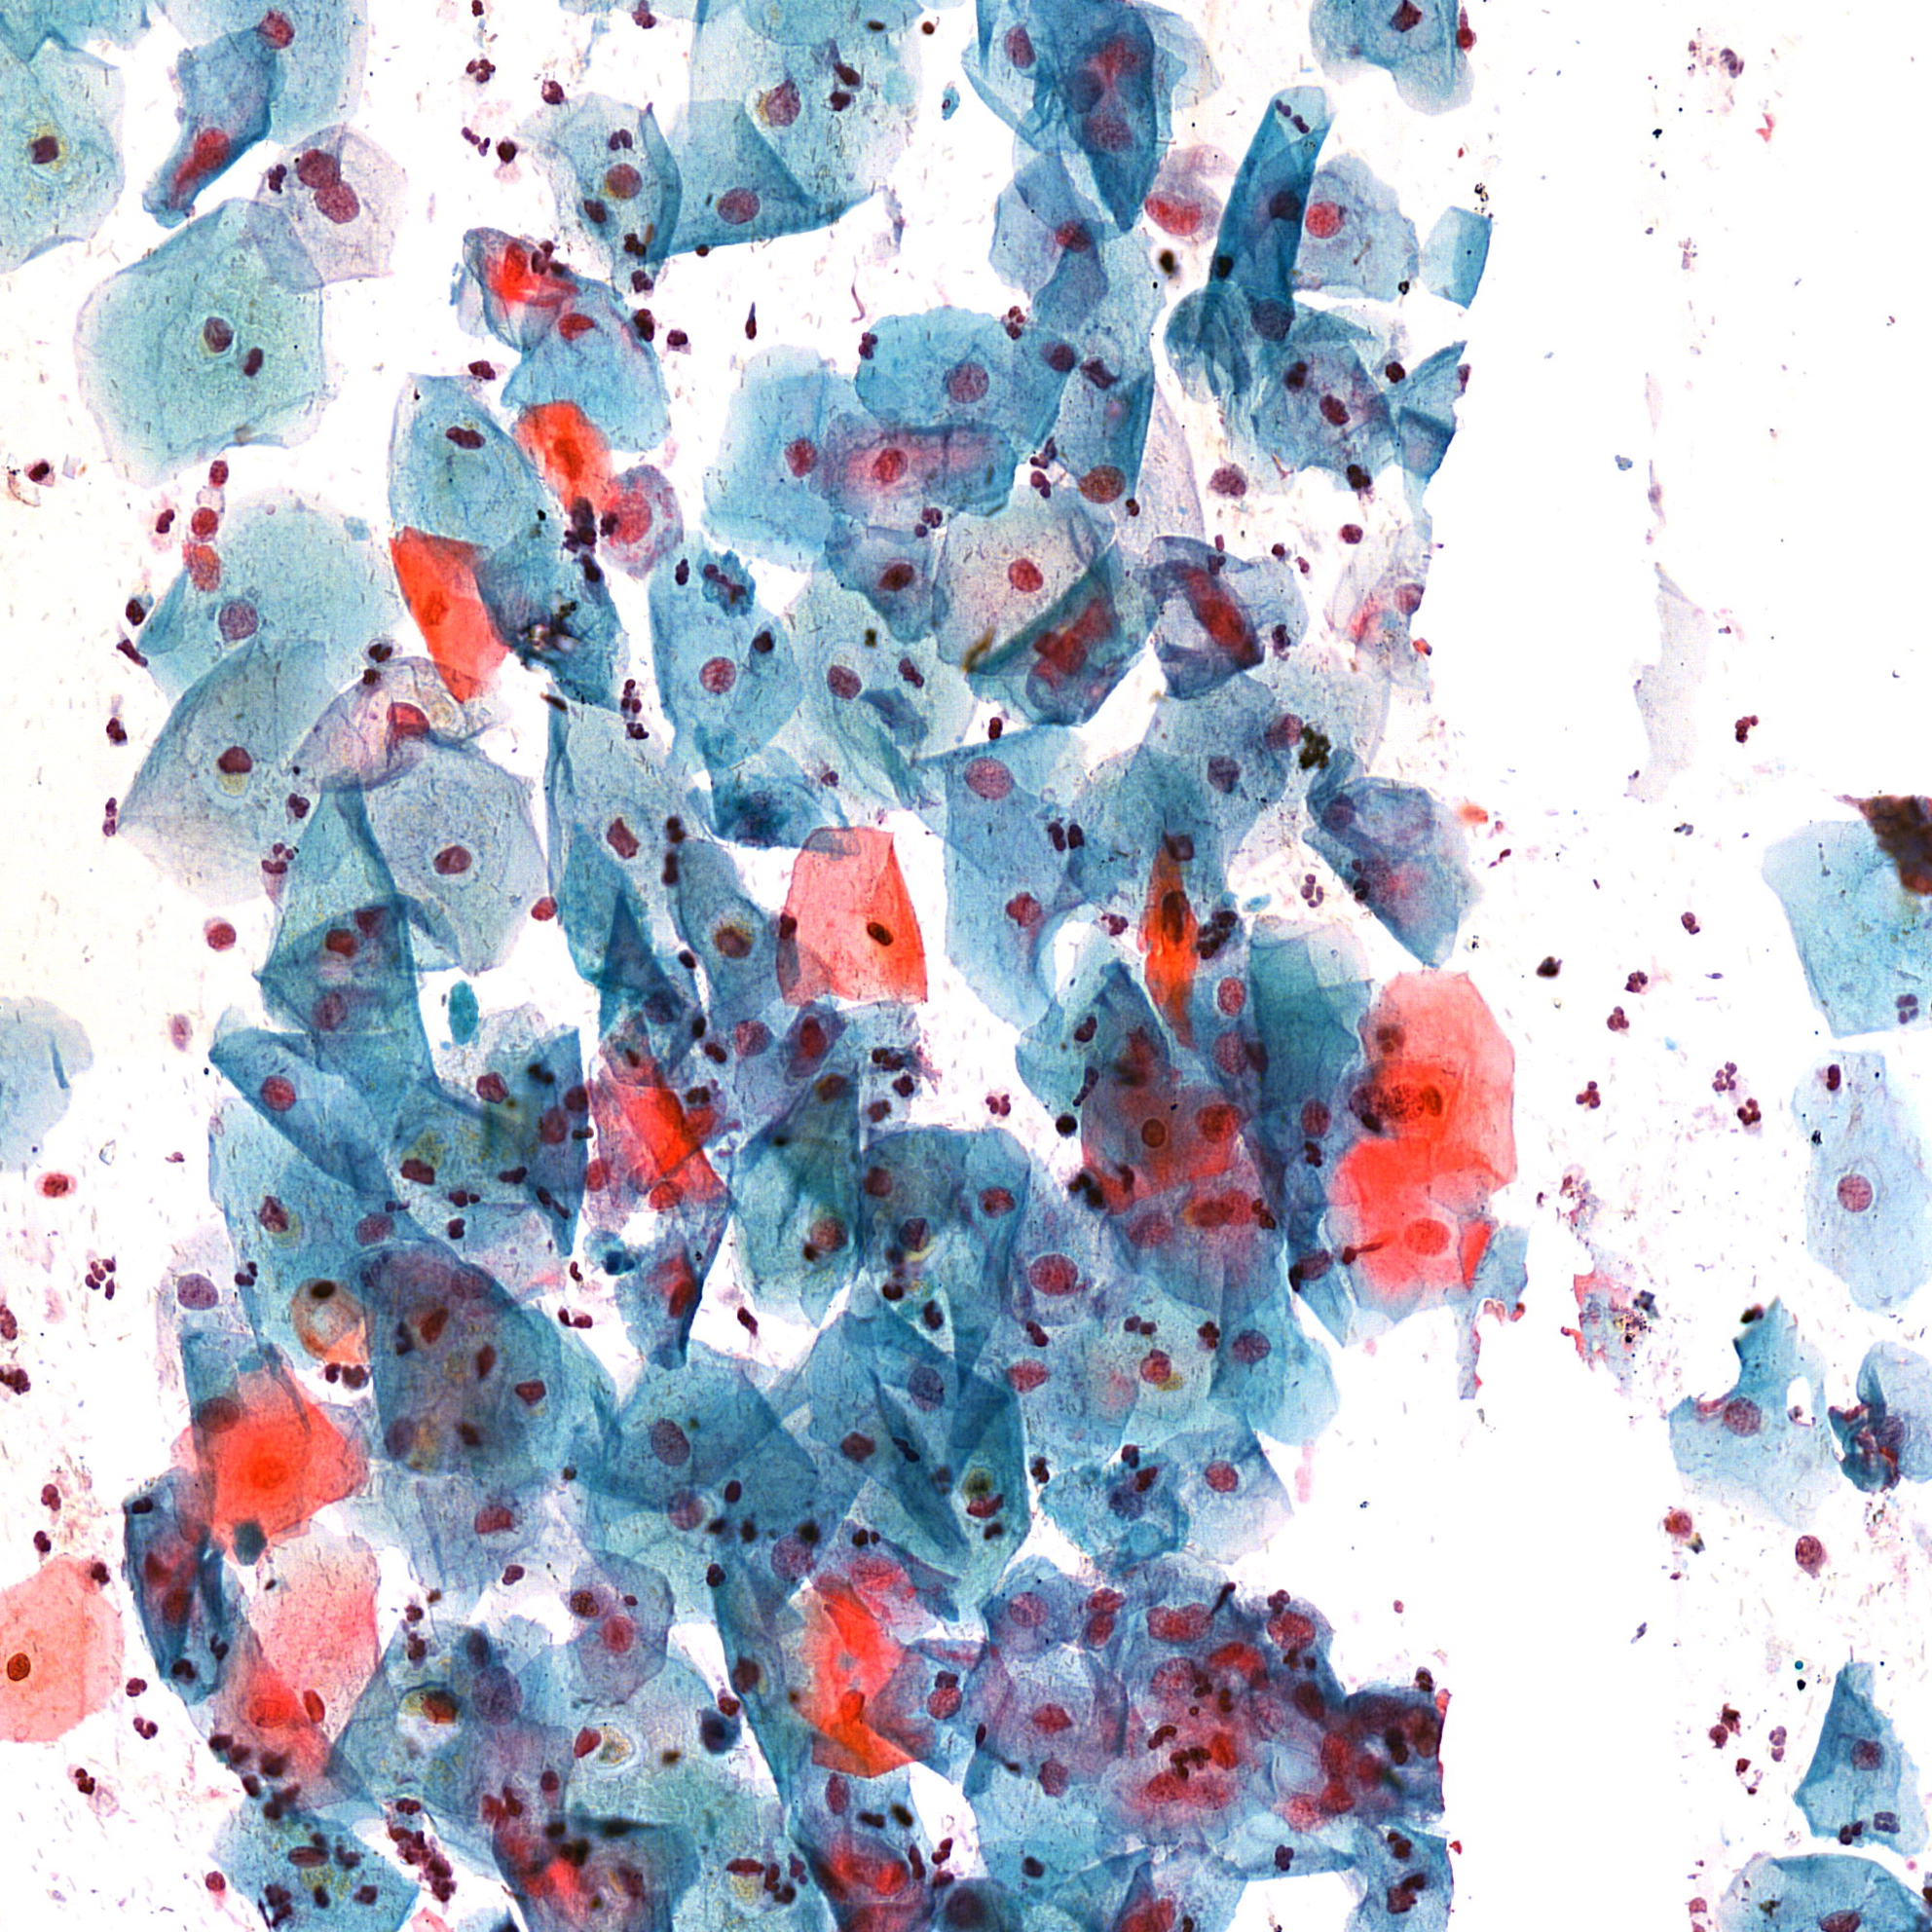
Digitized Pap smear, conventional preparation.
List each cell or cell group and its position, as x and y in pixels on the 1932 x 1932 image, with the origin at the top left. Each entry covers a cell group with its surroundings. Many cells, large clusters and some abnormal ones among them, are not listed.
1. Normal cells (NILM): x=1396, y=53
2. Abnormal epithelial cells: x=263, y=65
3. Normal cells (NILM): x=55, y=185
4. Normal cells (NILM): x=1389, y=850
5. Normal cells (NILM): x=1879, y=1207
6. Normal cells (NILM): x=152, y=1542
7. Normal cells (NILM): x=58, y=1653
8. Normal cells (NILM): x=1865, y=1753